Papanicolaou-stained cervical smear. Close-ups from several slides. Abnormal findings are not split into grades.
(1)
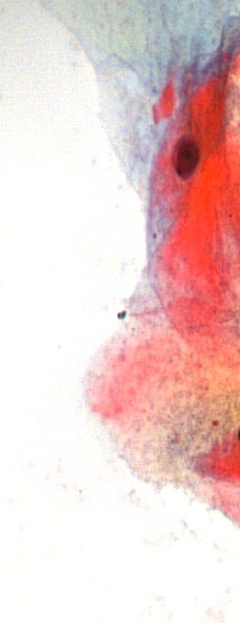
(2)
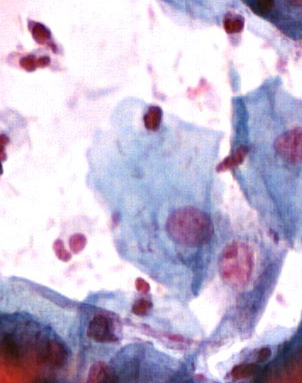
Image 1: no epithelial abnormality (NILM)
Image 2: abnormal cells (epithelial cell abnormality)